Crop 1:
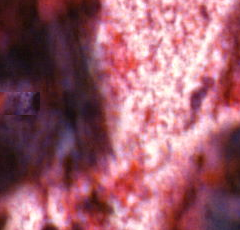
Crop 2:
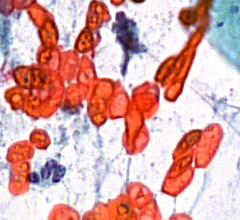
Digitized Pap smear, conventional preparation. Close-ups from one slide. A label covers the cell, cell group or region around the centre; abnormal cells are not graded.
Crop 1: not suitable for evaluation
Crop 2: not suitable for evaluation